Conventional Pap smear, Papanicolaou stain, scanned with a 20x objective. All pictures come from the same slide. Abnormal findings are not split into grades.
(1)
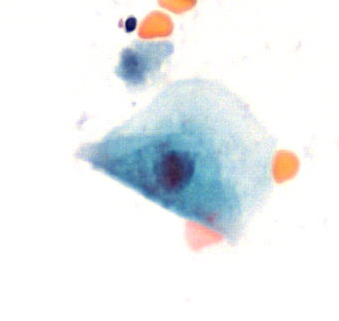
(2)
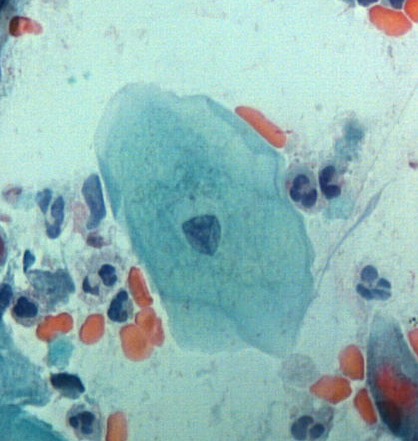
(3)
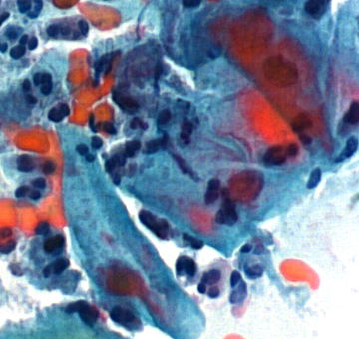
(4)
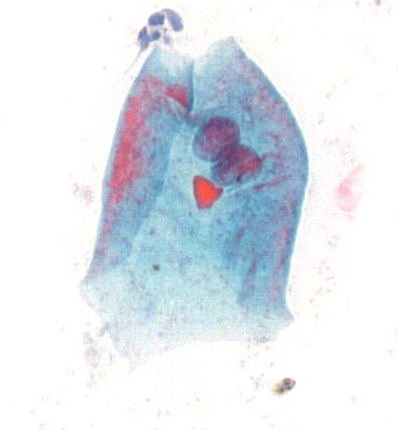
Image 1: no epithelial abnormality (NILM)
Image 2: no epithelial abnormality (NILM)
Image 3: no epithelial abnormality (NILM)
Image 4: no epithelial abnormality (NILM)